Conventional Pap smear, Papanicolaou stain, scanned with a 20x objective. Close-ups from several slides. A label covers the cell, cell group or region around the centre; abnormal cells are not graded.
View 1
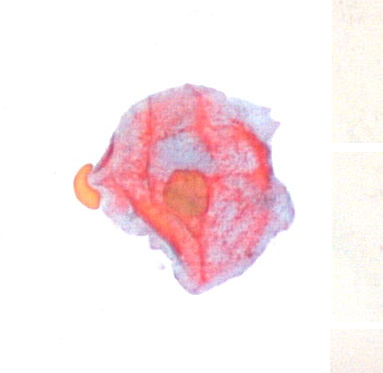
Screening result: normal, NILM
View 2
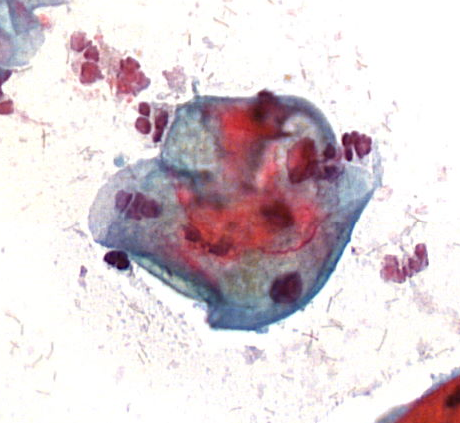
Screening result: normal, NILM
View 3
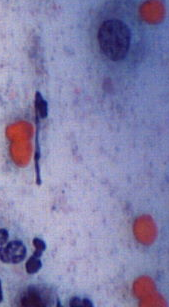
Screening result: not suitable for evaluation
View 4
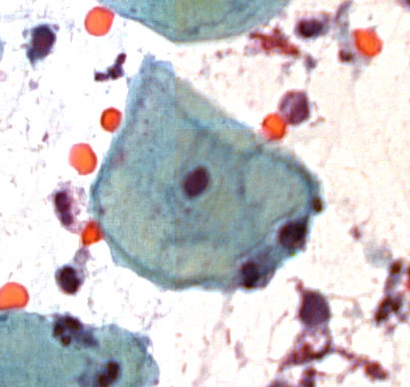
Screening result: normal, NILM